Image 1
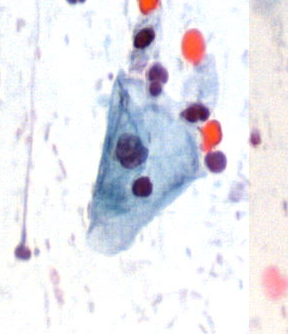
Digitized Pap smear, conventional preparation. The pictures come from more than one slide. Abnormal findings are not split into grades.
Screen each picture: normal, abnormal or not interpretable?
Read as normal cells (NILM).
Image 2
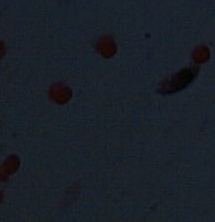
Read as not interpretable.
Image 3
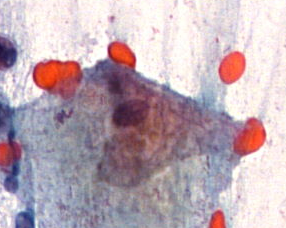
Classified as normal cells (NILM).
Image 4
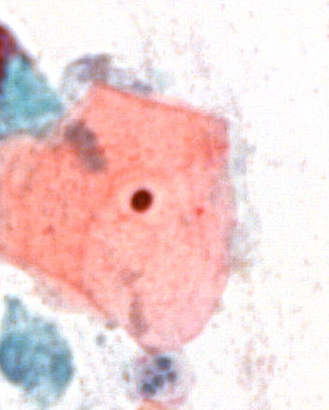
Classified as normal cells (NILM).
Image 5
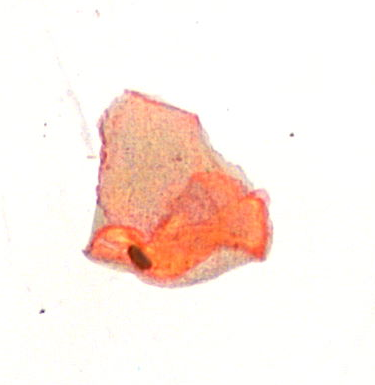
Interpretation: normal cells (NILM).